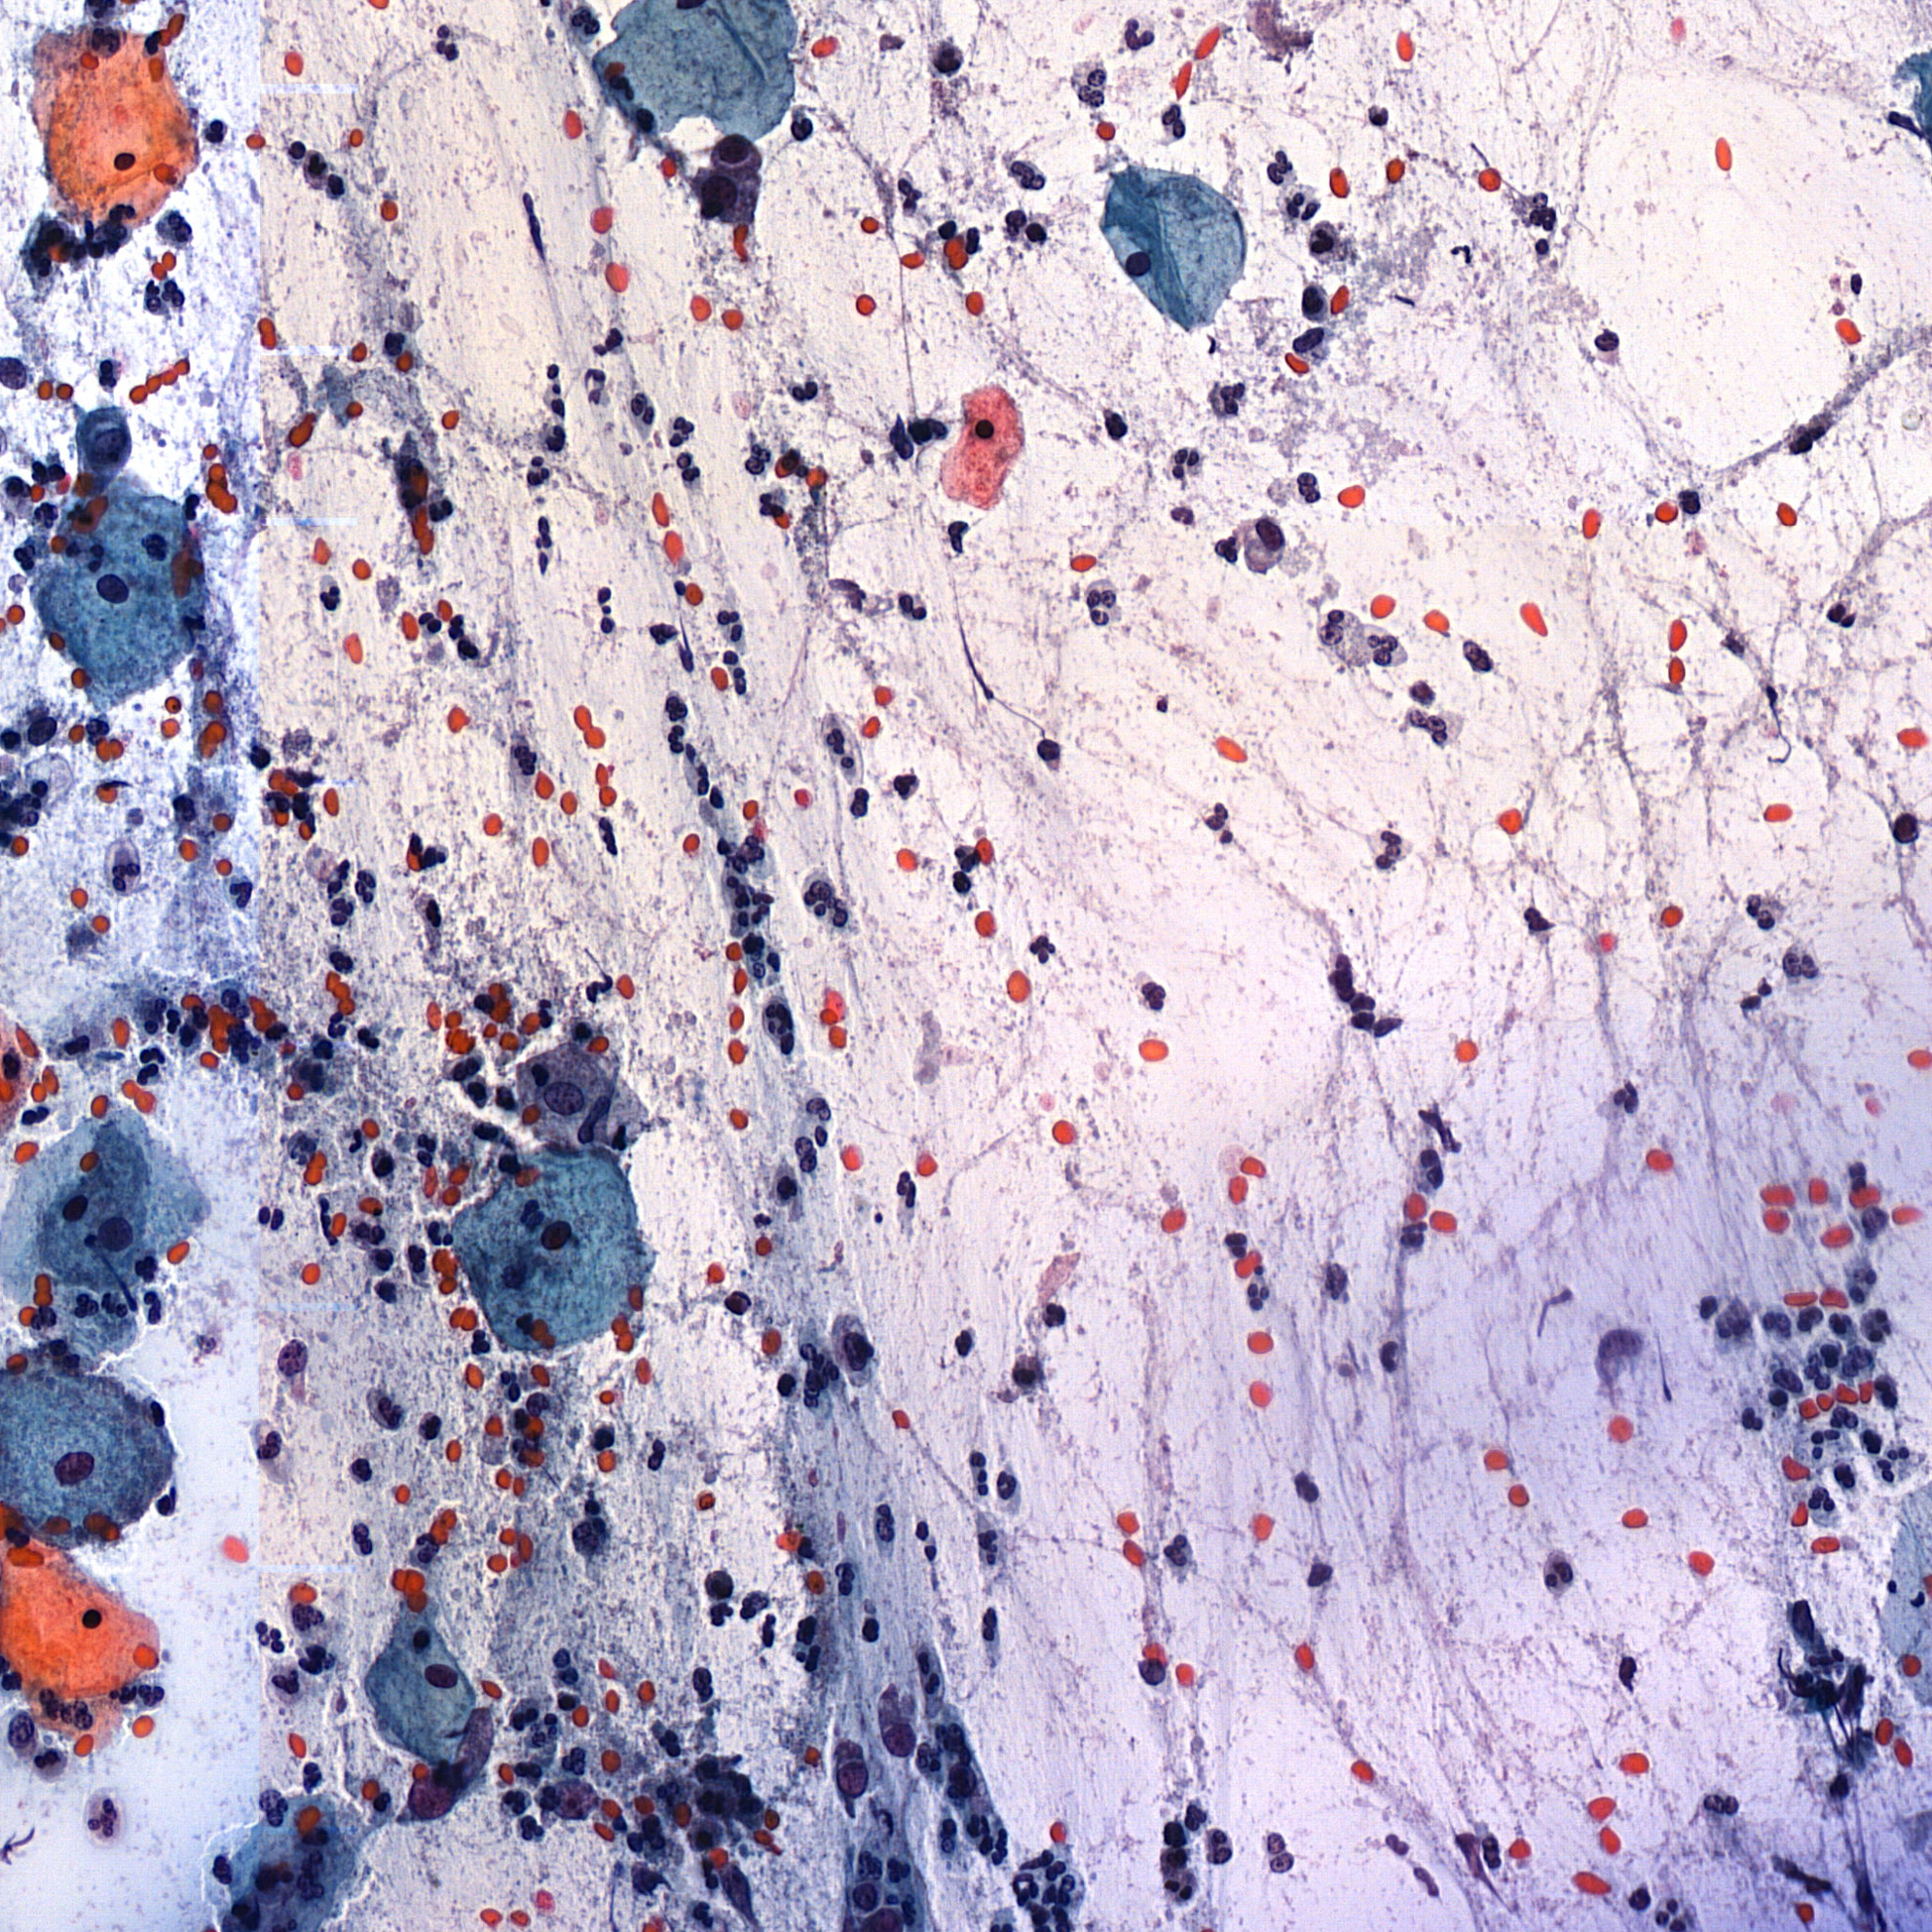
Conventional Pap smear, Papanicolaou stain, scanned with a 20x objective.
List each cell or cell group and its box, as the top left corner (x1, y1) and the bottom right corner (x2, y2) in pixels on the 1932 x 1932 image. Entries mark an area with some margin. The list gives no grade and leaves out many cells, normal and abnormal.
1. Not interpretable: x1=1818, y1=0, x2=1932, y2=199
2. Not interpretable: x1=512, y1=0, x2=888, y2=216
3. Normal cells (NILM): x1=1018, y1=81, x2=1330, y2=404
4. Not interpretable: x1=600, y1=616, x2=945, y2=894
5. Normal cells (NILM): x1=0, y1=1260, x2=271, y2=1595
6. Not interpretable: x1=1362, y1=1757, x2=1614, y2=1932